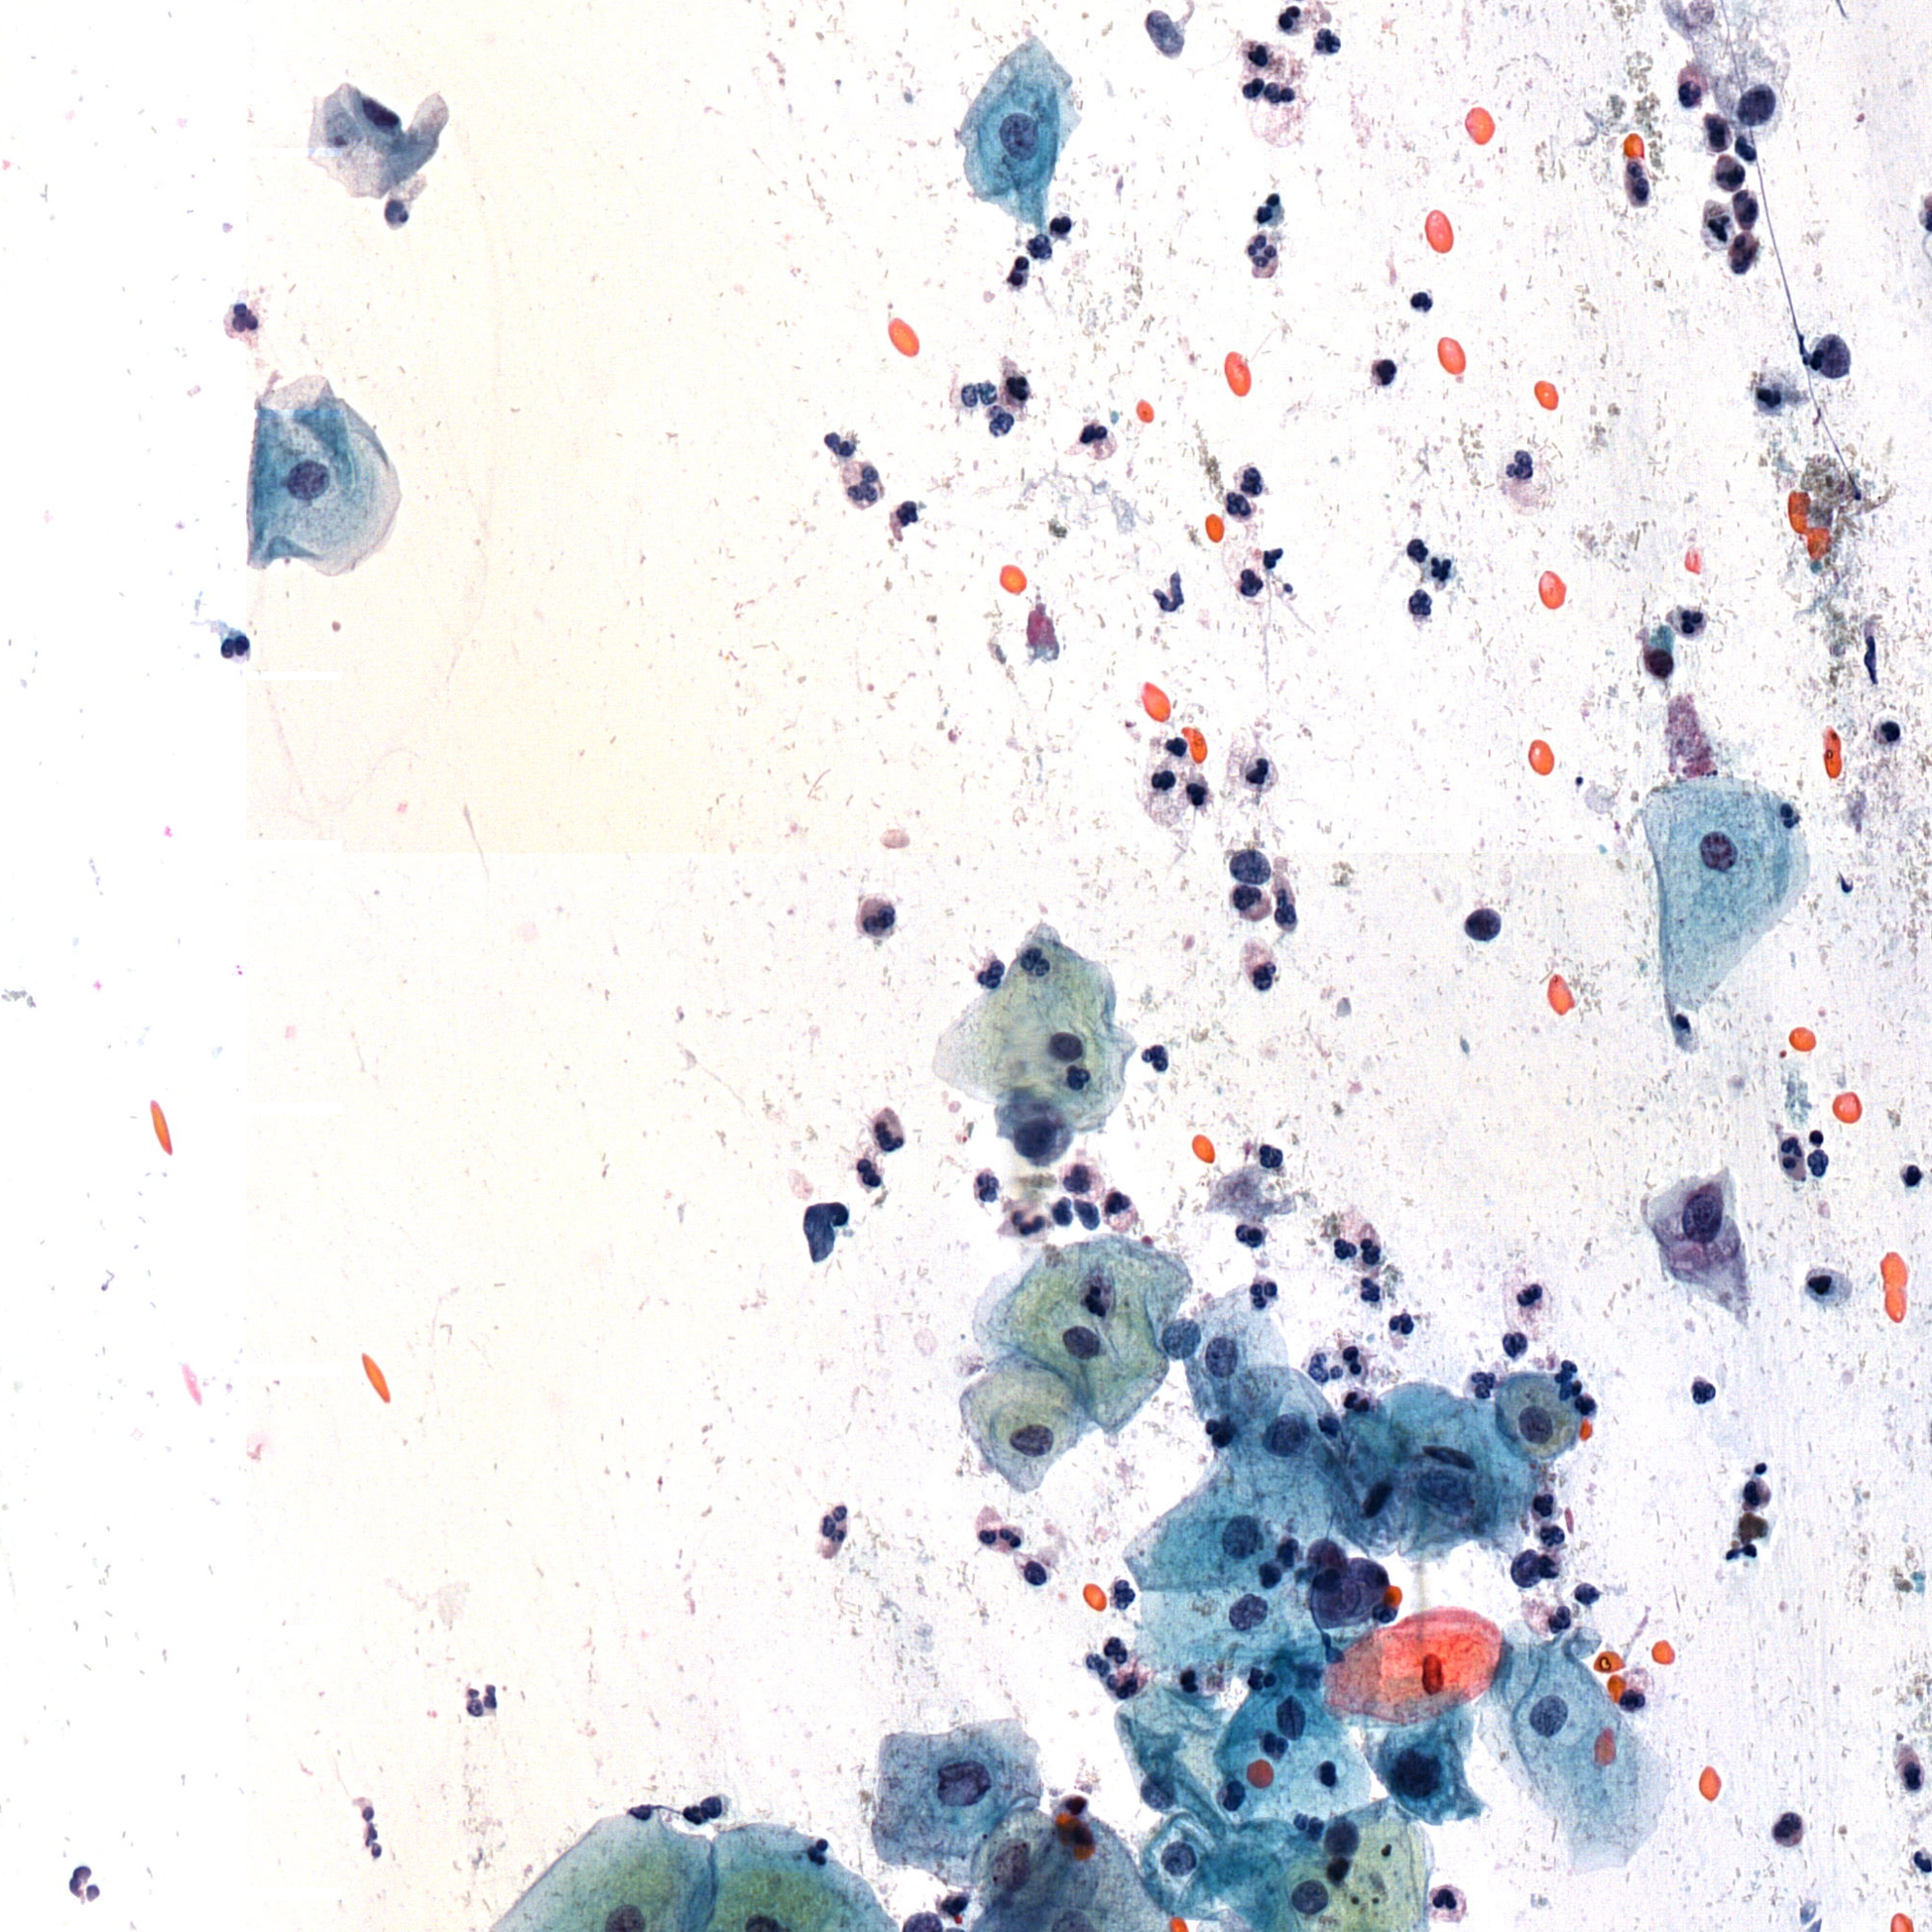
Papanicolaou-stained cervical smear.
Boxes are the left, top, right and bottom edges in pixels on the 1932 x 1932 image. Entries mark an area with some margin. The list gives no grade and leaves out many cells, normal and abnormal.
Abnormal cells (epithelial cell abnormality) at left=871, top=0, right=1157, bottom=296
Normal, NILM at left=152, top=313, right=469, bottom=655
Abnormal cells (epithelial cell abnormality) at left=1576, top=1139, right=1835, bottom=1387
Abnormal cells (epithelial cell abnormality) at left=778, top=1639, right=1133, bottom=1931
Abnormal cells (epithelial cell abnormality) at left=890, top=1768, right=1205, bottom=1932